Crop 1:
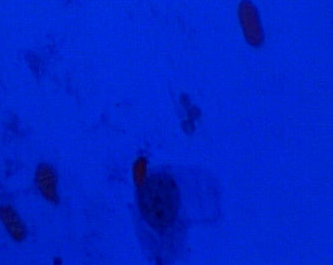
Cervical cytology (conventional smear), Papanicolaou stain.
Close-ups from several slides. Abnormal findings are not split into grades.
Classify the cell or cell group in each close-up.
Seen here: not suitable for evaluation.
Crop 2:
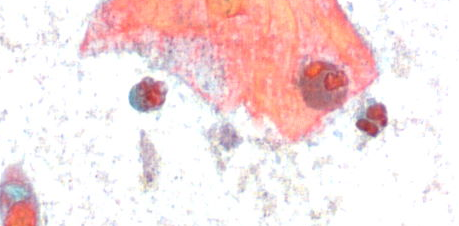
Read as normal, NILM.
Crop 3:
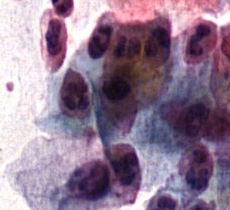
Interpretation: not suitable for evaluation.
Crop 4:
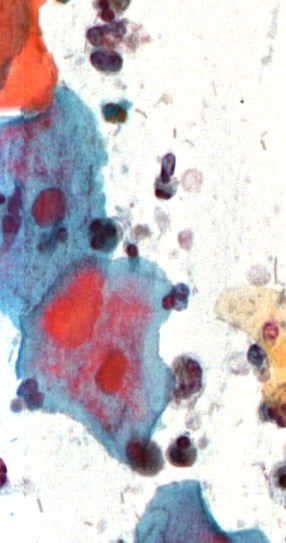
Read as normal, NILM.
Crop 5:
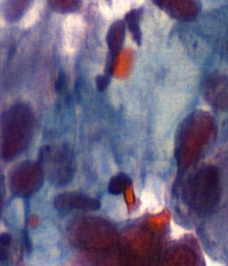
Classified as normal, NILM.
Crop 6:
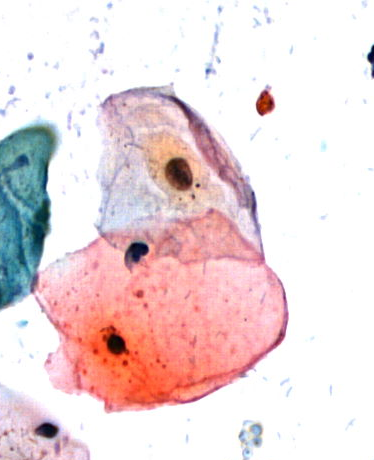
Seen here: normal, NILM.